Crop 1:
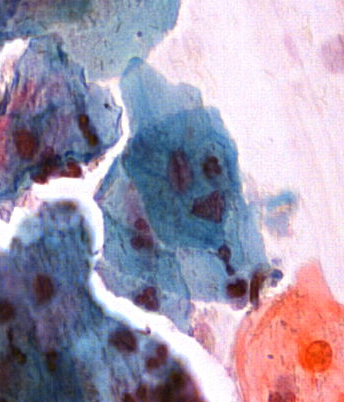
Papanicolaou-stained cervical smear.
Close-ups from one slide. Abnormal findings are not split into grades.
Seen here: normal cells (NILM).
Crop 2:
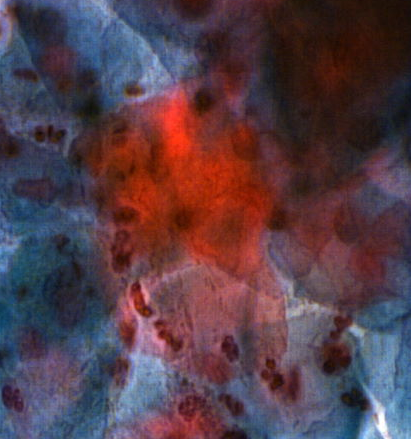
Classified as normal cells (NILM).